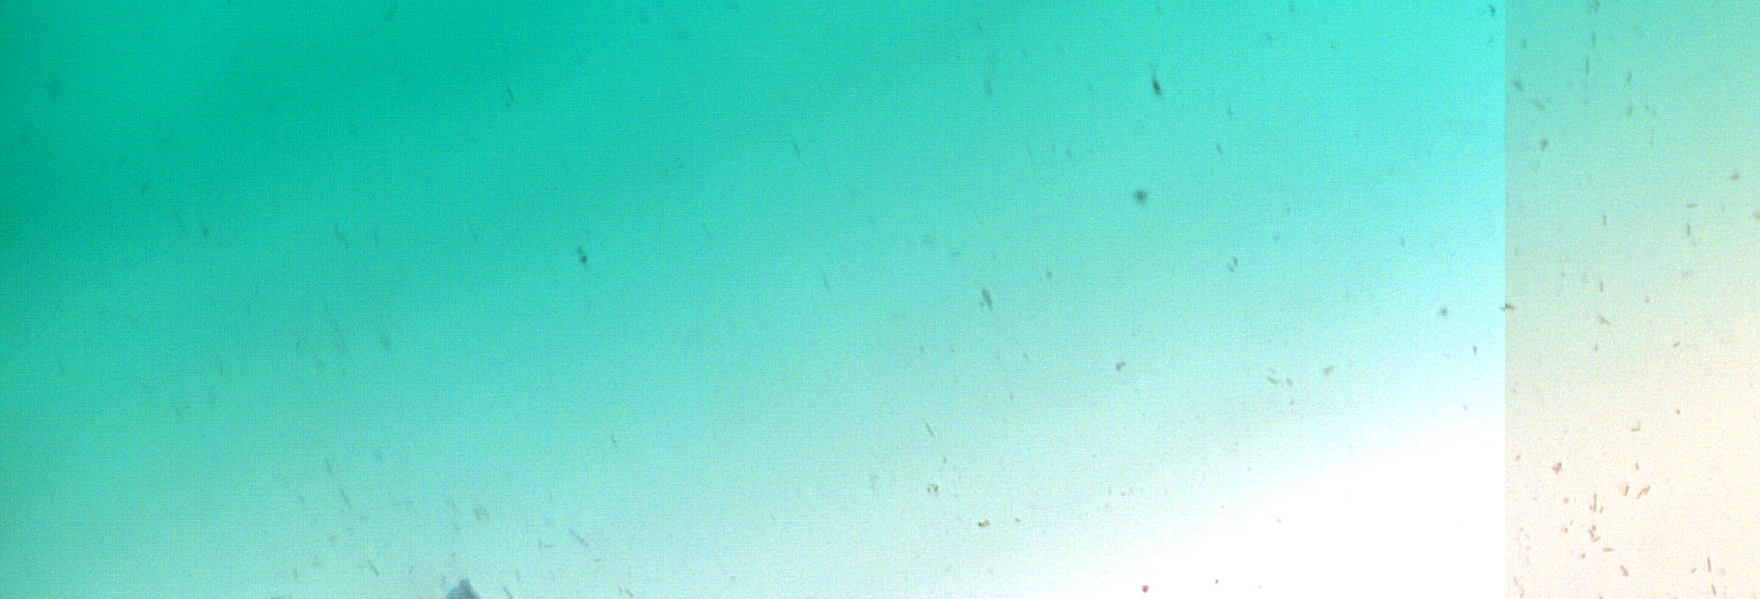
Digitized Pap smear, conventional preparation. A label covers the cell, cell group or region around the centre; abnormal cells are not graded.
Seen here: not suitable for evaluation.